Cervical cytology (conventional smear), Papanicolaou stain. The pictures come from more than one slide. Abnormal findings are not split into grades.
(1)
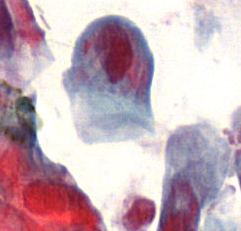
Seen here: epithelial cell abnormality.
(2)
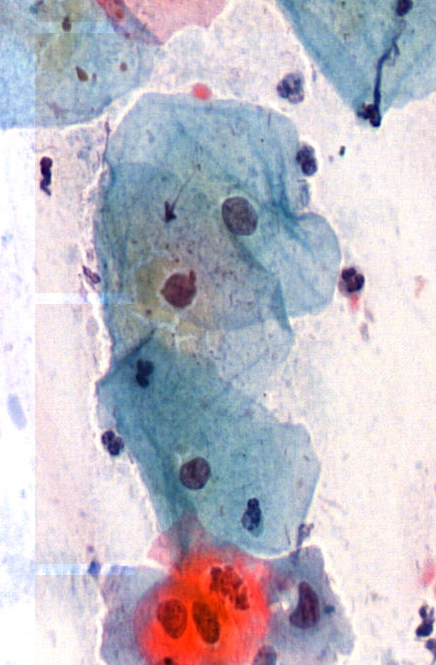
Read as normal cells (NILM).
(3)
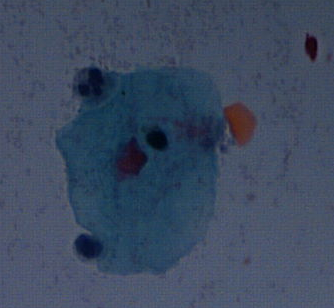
Classified as normal cells (NILM).
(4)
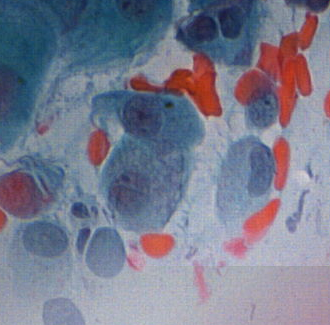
Classified as normal cells (NILM).
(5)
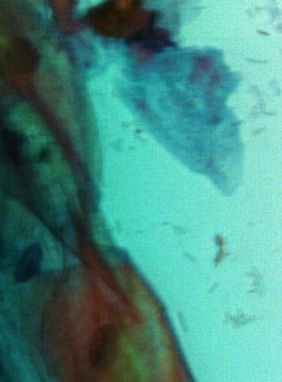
Seen here: unsuitable for assessment.